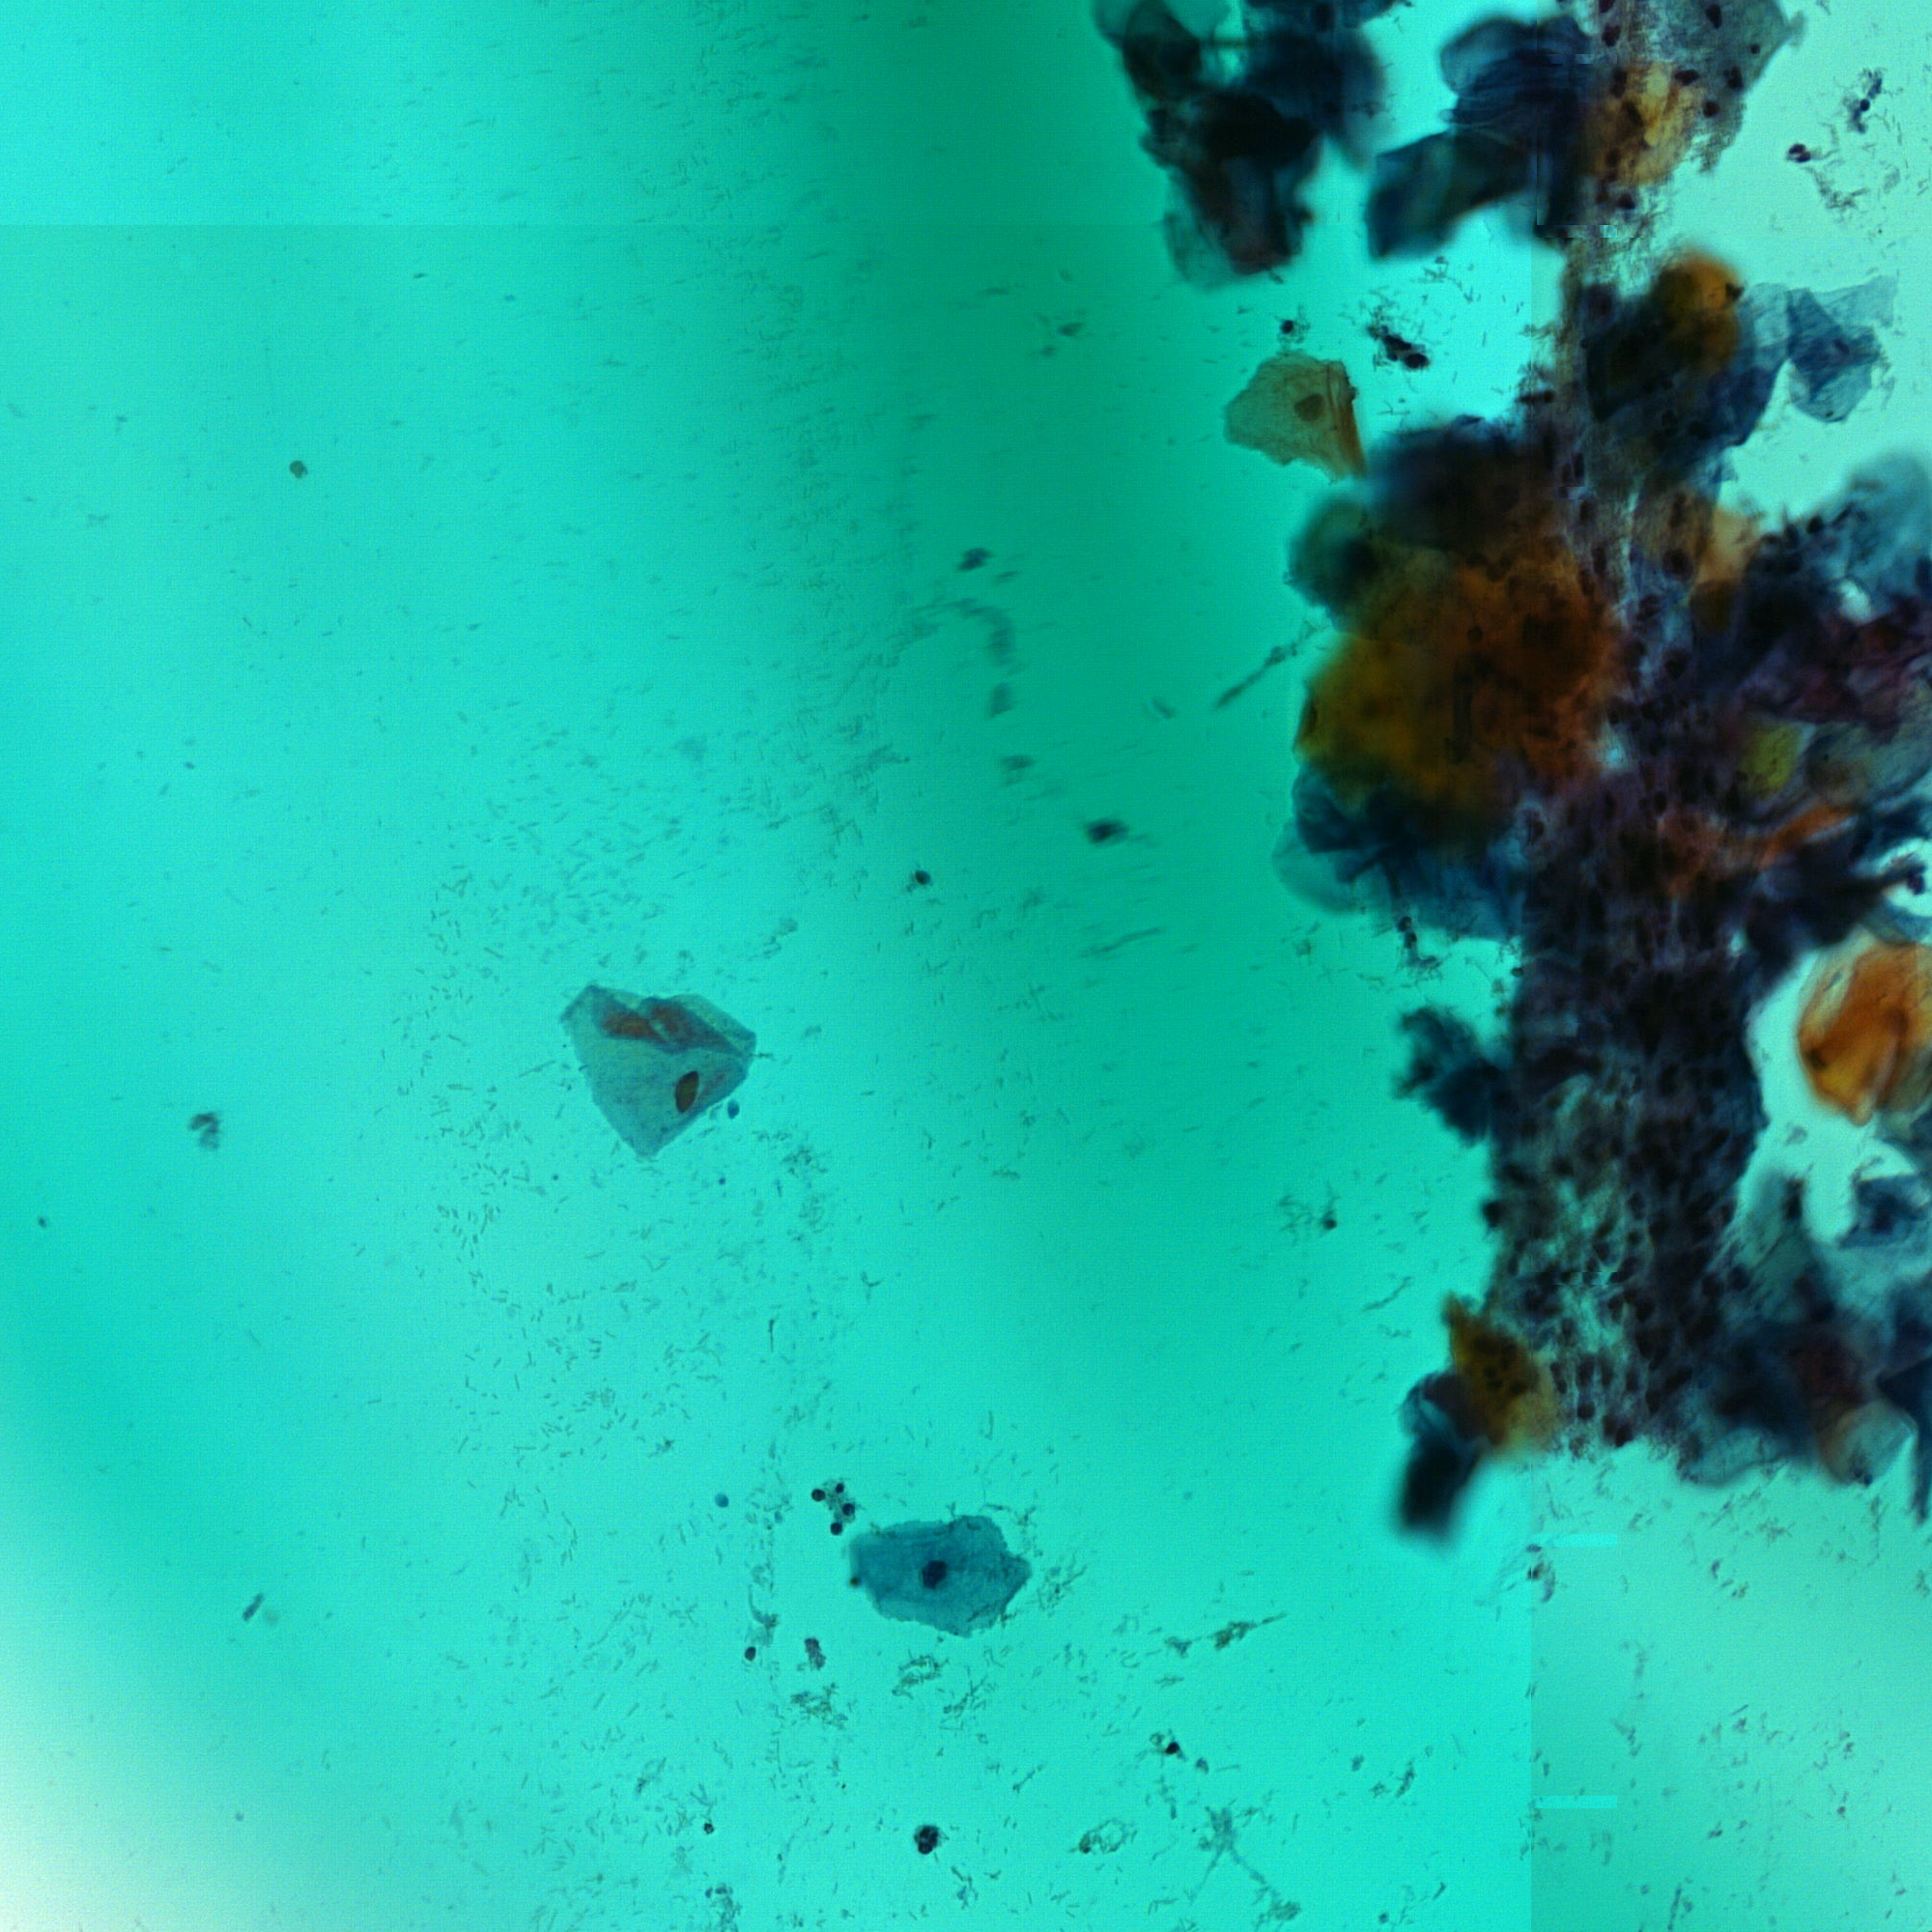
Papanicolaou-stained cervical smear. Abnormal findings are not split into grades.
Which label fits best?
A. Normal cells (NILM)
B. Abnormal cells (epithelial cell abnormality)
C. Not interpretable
C. Not interpretable